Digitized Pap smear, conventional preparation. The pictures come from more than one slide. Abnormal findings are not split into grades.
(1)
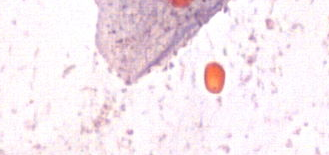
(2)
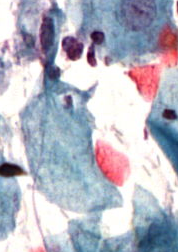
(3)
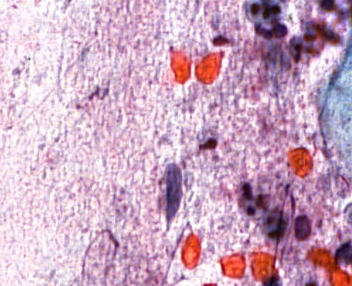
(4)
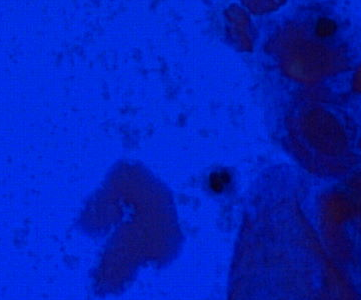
Image 1: not interpretable
Image 2: not interpretable
Image 3: not interpretable
Image 4: not interpretable